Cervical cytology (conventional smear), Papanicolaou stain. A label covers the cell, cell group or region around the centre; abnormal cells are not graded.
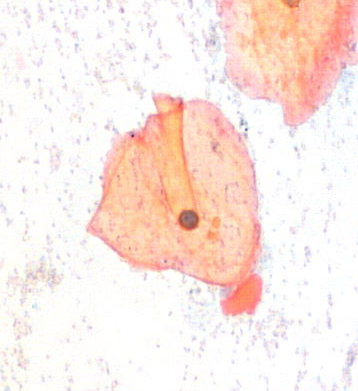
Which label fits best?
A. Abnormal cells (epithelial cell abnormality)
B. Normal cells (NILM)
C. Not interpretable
B. Normal cells (NILM)